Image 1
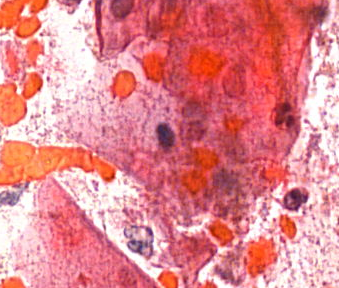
Papanicolaou-stained cervical smear.
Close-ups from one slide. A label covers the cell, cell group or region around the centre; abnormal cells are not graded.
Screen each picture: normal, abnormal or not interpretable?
Seen here: not suitable for evaluation.
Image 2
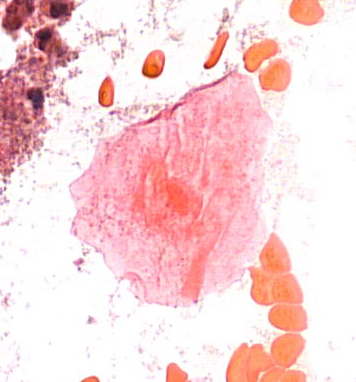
Not suitable for evaluation.
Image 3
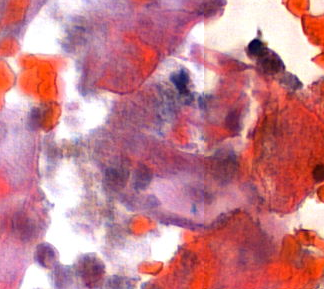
Not suitable for evaluation.
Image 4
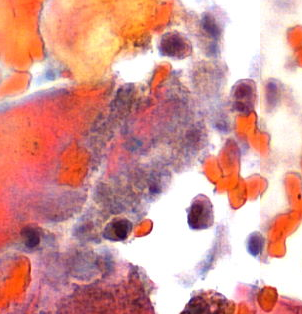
Interpretation: not suitable for evaluation.
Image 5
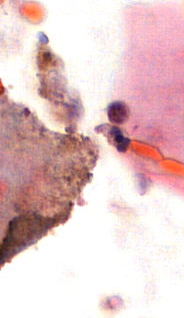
Interpretation: not suitable for evaluation.